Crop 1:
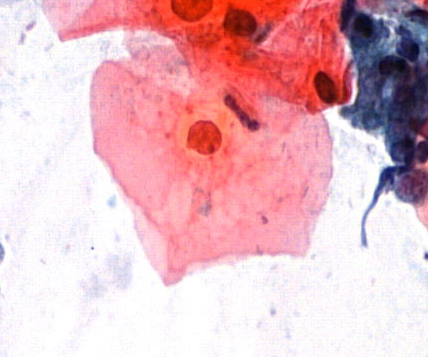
Digitized Pap smear, conventional preparation.
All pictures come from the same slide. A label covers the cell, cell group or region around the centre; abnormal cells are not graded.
Screening result: no epithelial abnormality (NILM)
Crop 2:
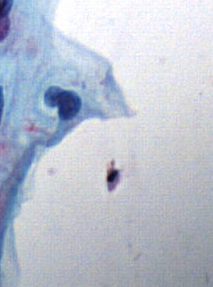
Screening result: unsuitable for assessment
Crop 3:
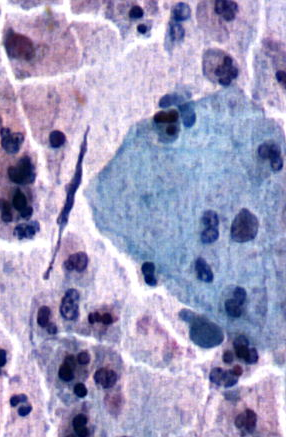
Screening result: no epithelial abnormality (NILM)
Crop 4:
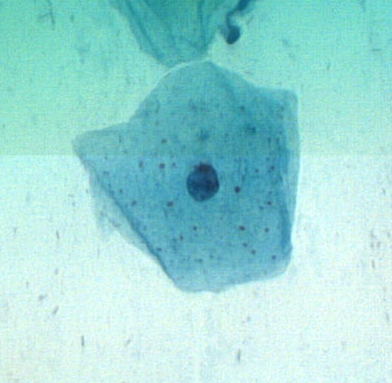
Screening result: no epithelial abnormality (NILM)
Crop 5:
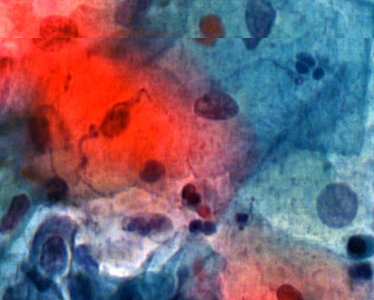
Screening result: no epithelial abnormality (NILM)